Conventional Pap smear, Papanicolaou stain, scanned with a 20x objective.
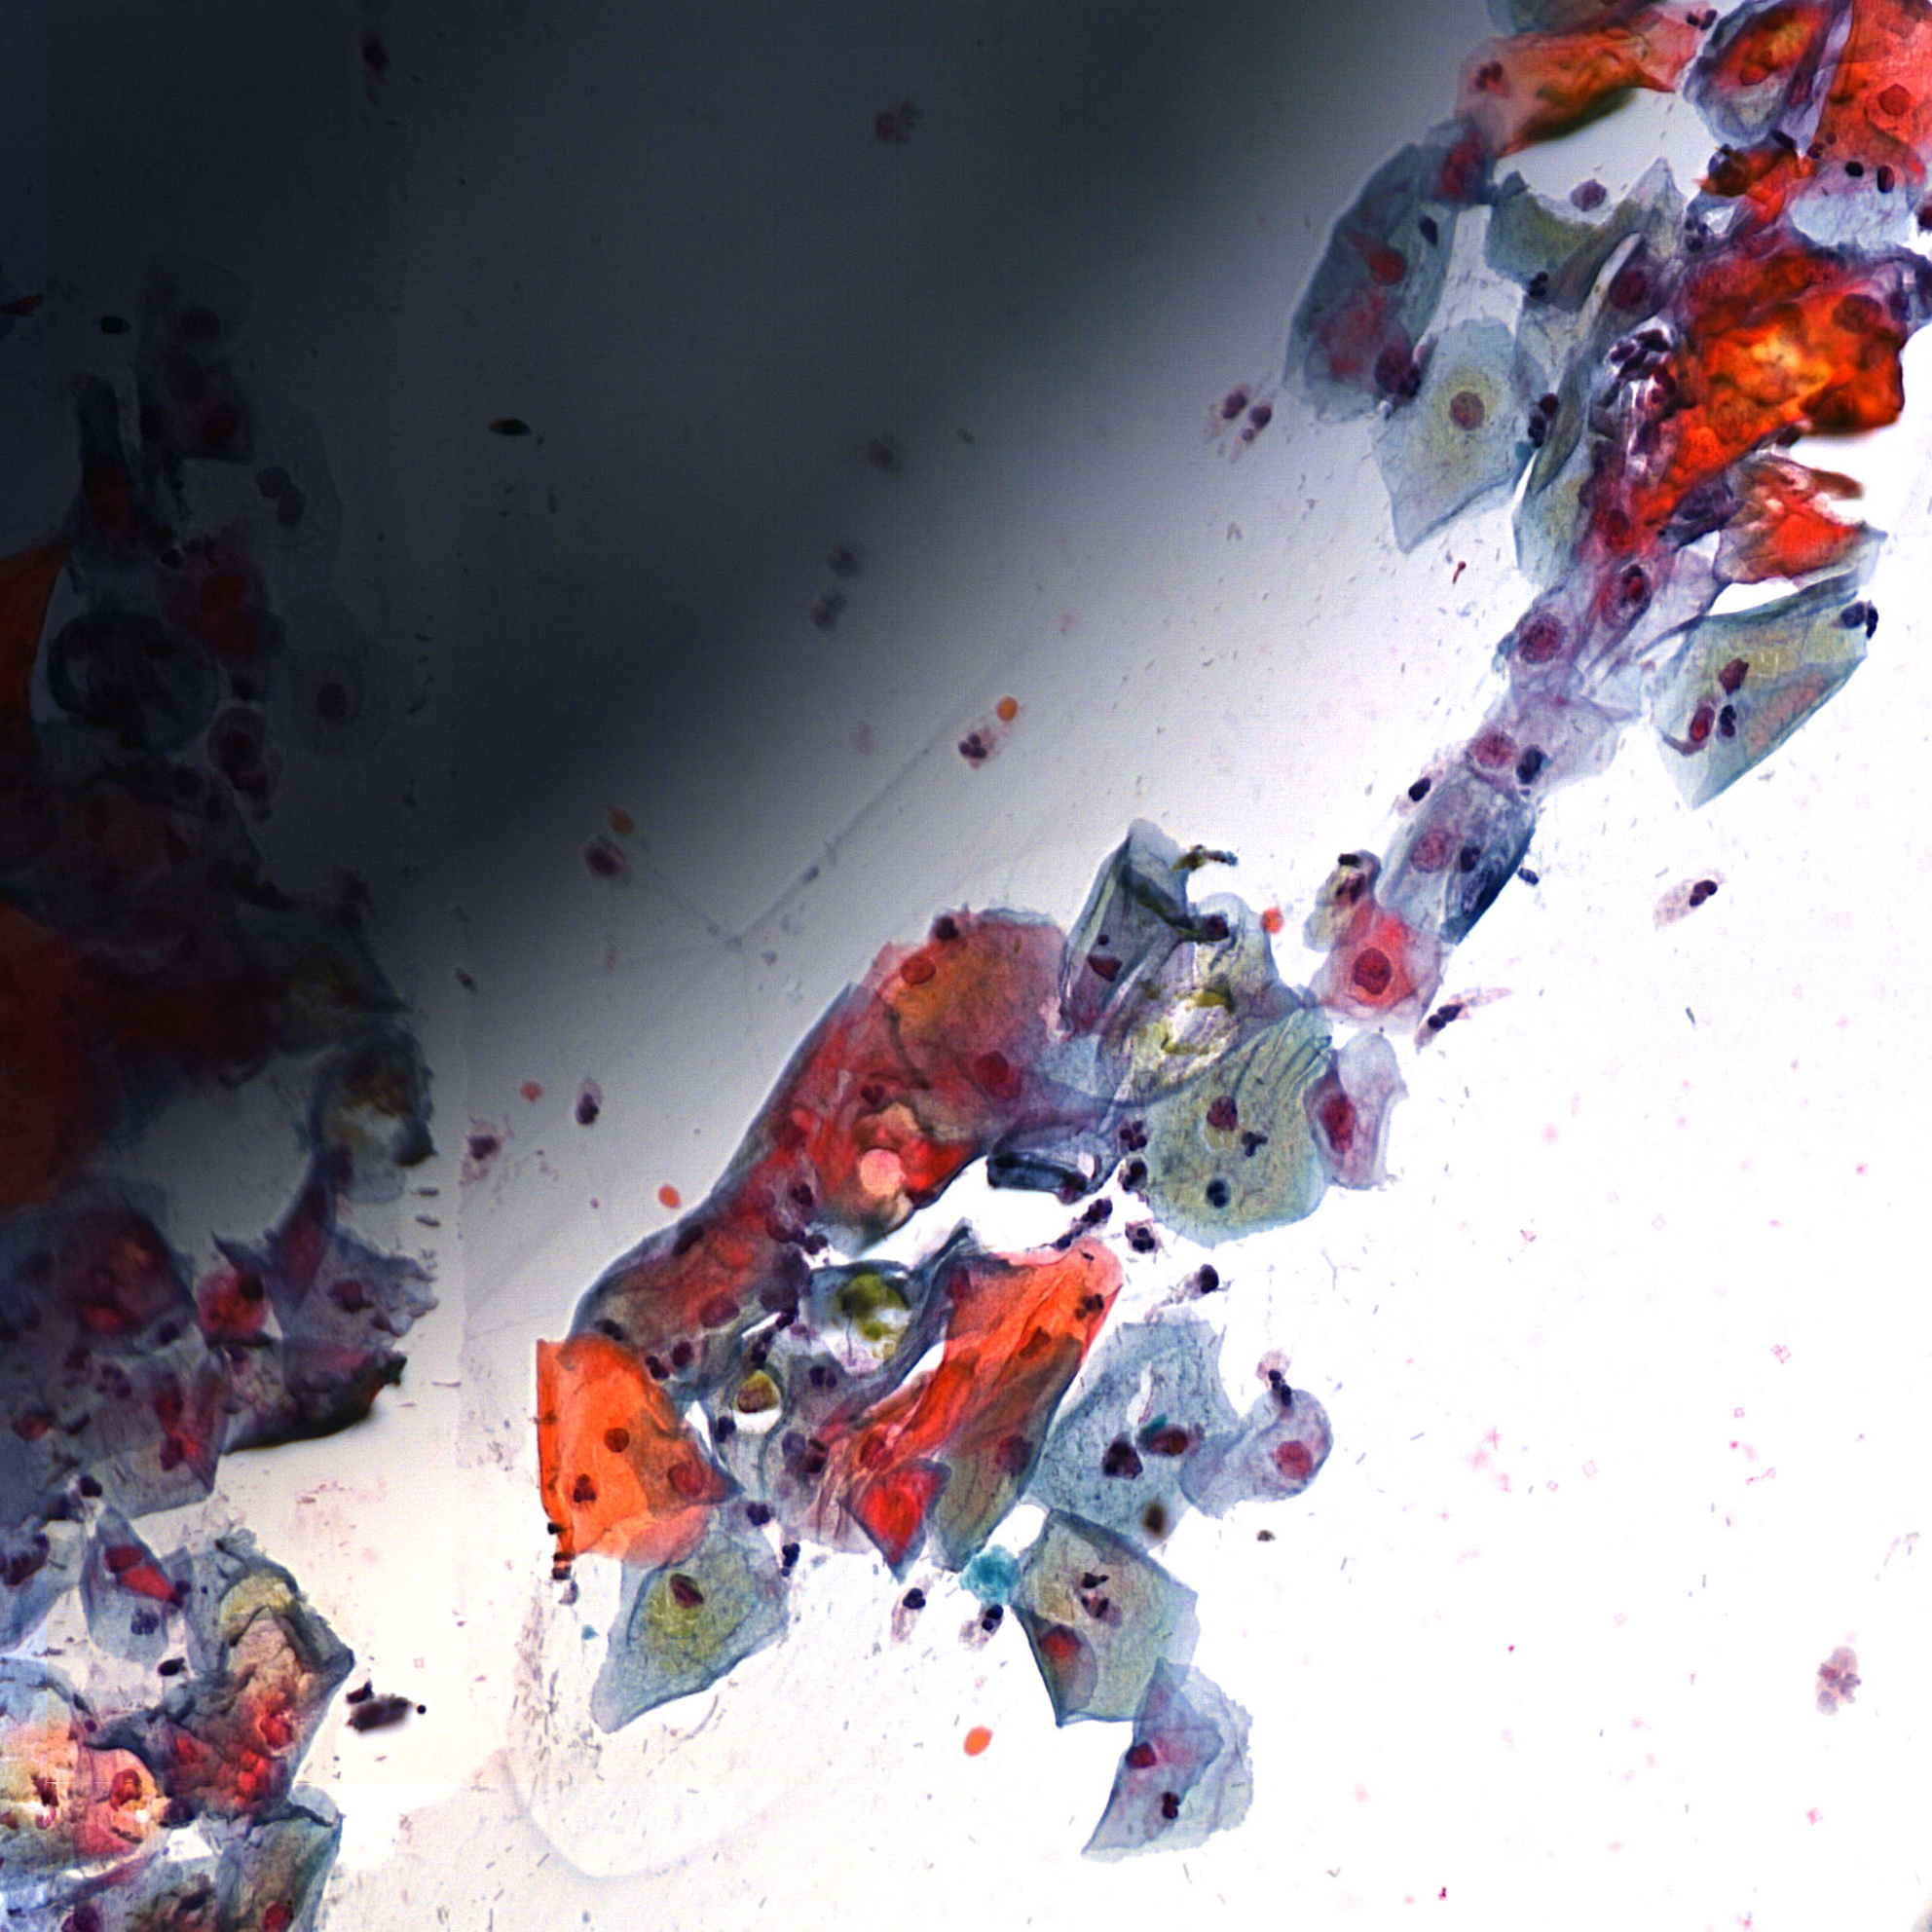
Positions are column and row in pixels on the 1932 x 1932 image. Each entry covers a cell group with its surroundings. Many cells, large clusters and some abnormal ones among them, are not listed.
Not interpretable at column 24, row 656
Normal, NILM at column 1137, row 891
Abnormal epithelial cells at column 1422, row 911
Normal, NILM at column 644, row 1278
Normal, NILM at column 40, row 1513
Not interpretable at column 47, row 1884